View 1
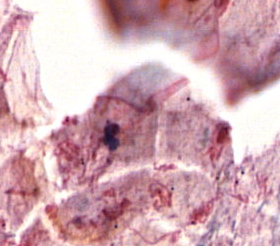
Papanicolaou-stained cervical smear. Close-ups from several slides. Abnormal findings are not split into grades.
Classified as not suitable for evaluation.
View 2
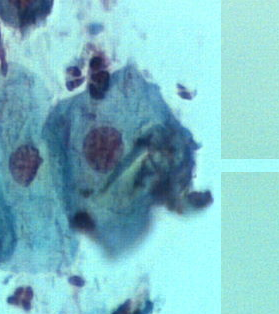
Classified as negative for intraepithelial lesion or malignancy (NILM).
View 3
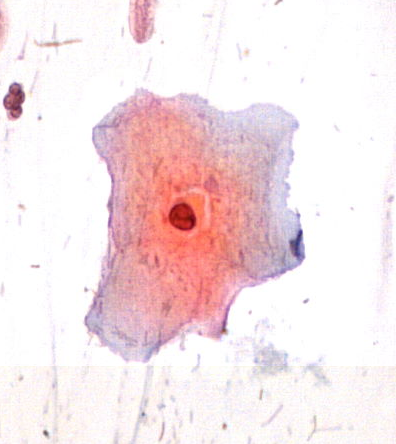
Classified as negative for intraepithelial lesion or malignancy (NILM).
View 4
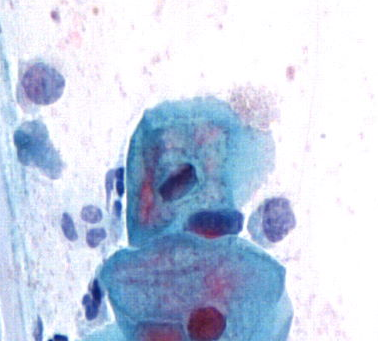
Negative for intraepithelial lesion or malignancy (NILM).
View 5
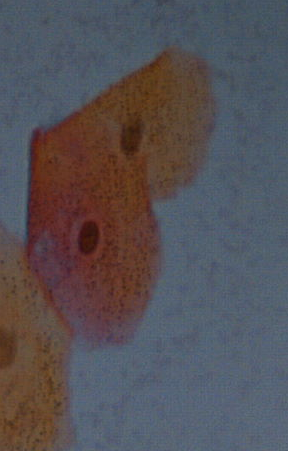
Negative for intraepithelial lesion or malignancy (NILM).